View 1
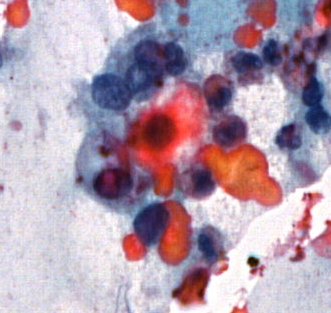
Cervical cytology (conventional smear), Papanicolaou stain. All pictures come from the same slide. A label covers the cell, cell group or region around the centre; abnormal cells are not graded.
Screening result: abnormal cells (epithelial cell abnormality)
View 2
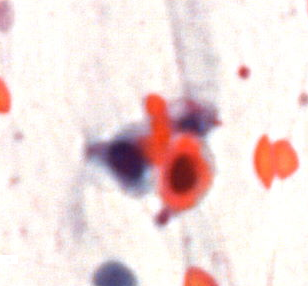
Screening result: abnormal cells (epithelial cell abnormality)
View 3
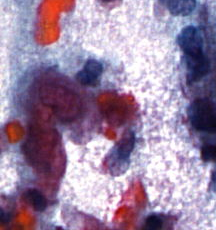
Screening result: abnormal cells (epithelial cell abnormality)
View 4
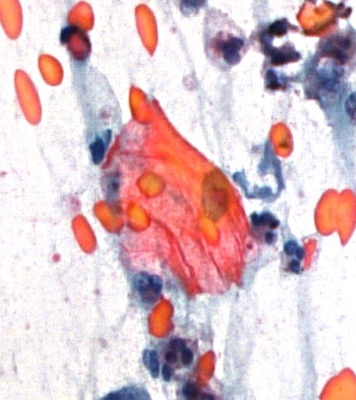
Screening result: abnormal cells (epithelial cell abnormality)